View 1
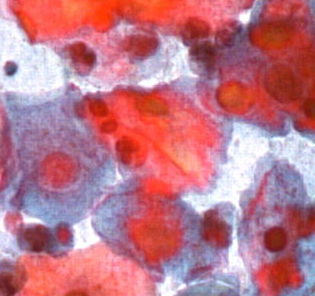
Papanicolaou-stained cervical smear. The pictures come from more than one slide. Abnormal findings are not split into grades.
Seen here: no epithelial abnormality (NILM).
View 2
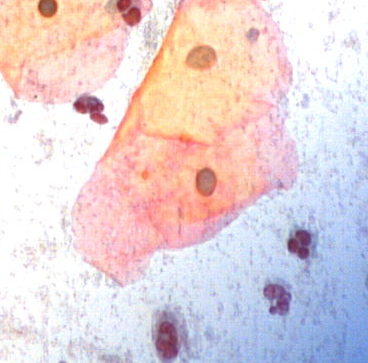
Seen here: no epithelial abnormality (NILM).
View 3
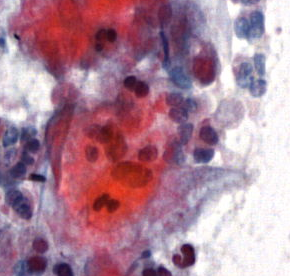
Seen here: unsuitable for assessment.